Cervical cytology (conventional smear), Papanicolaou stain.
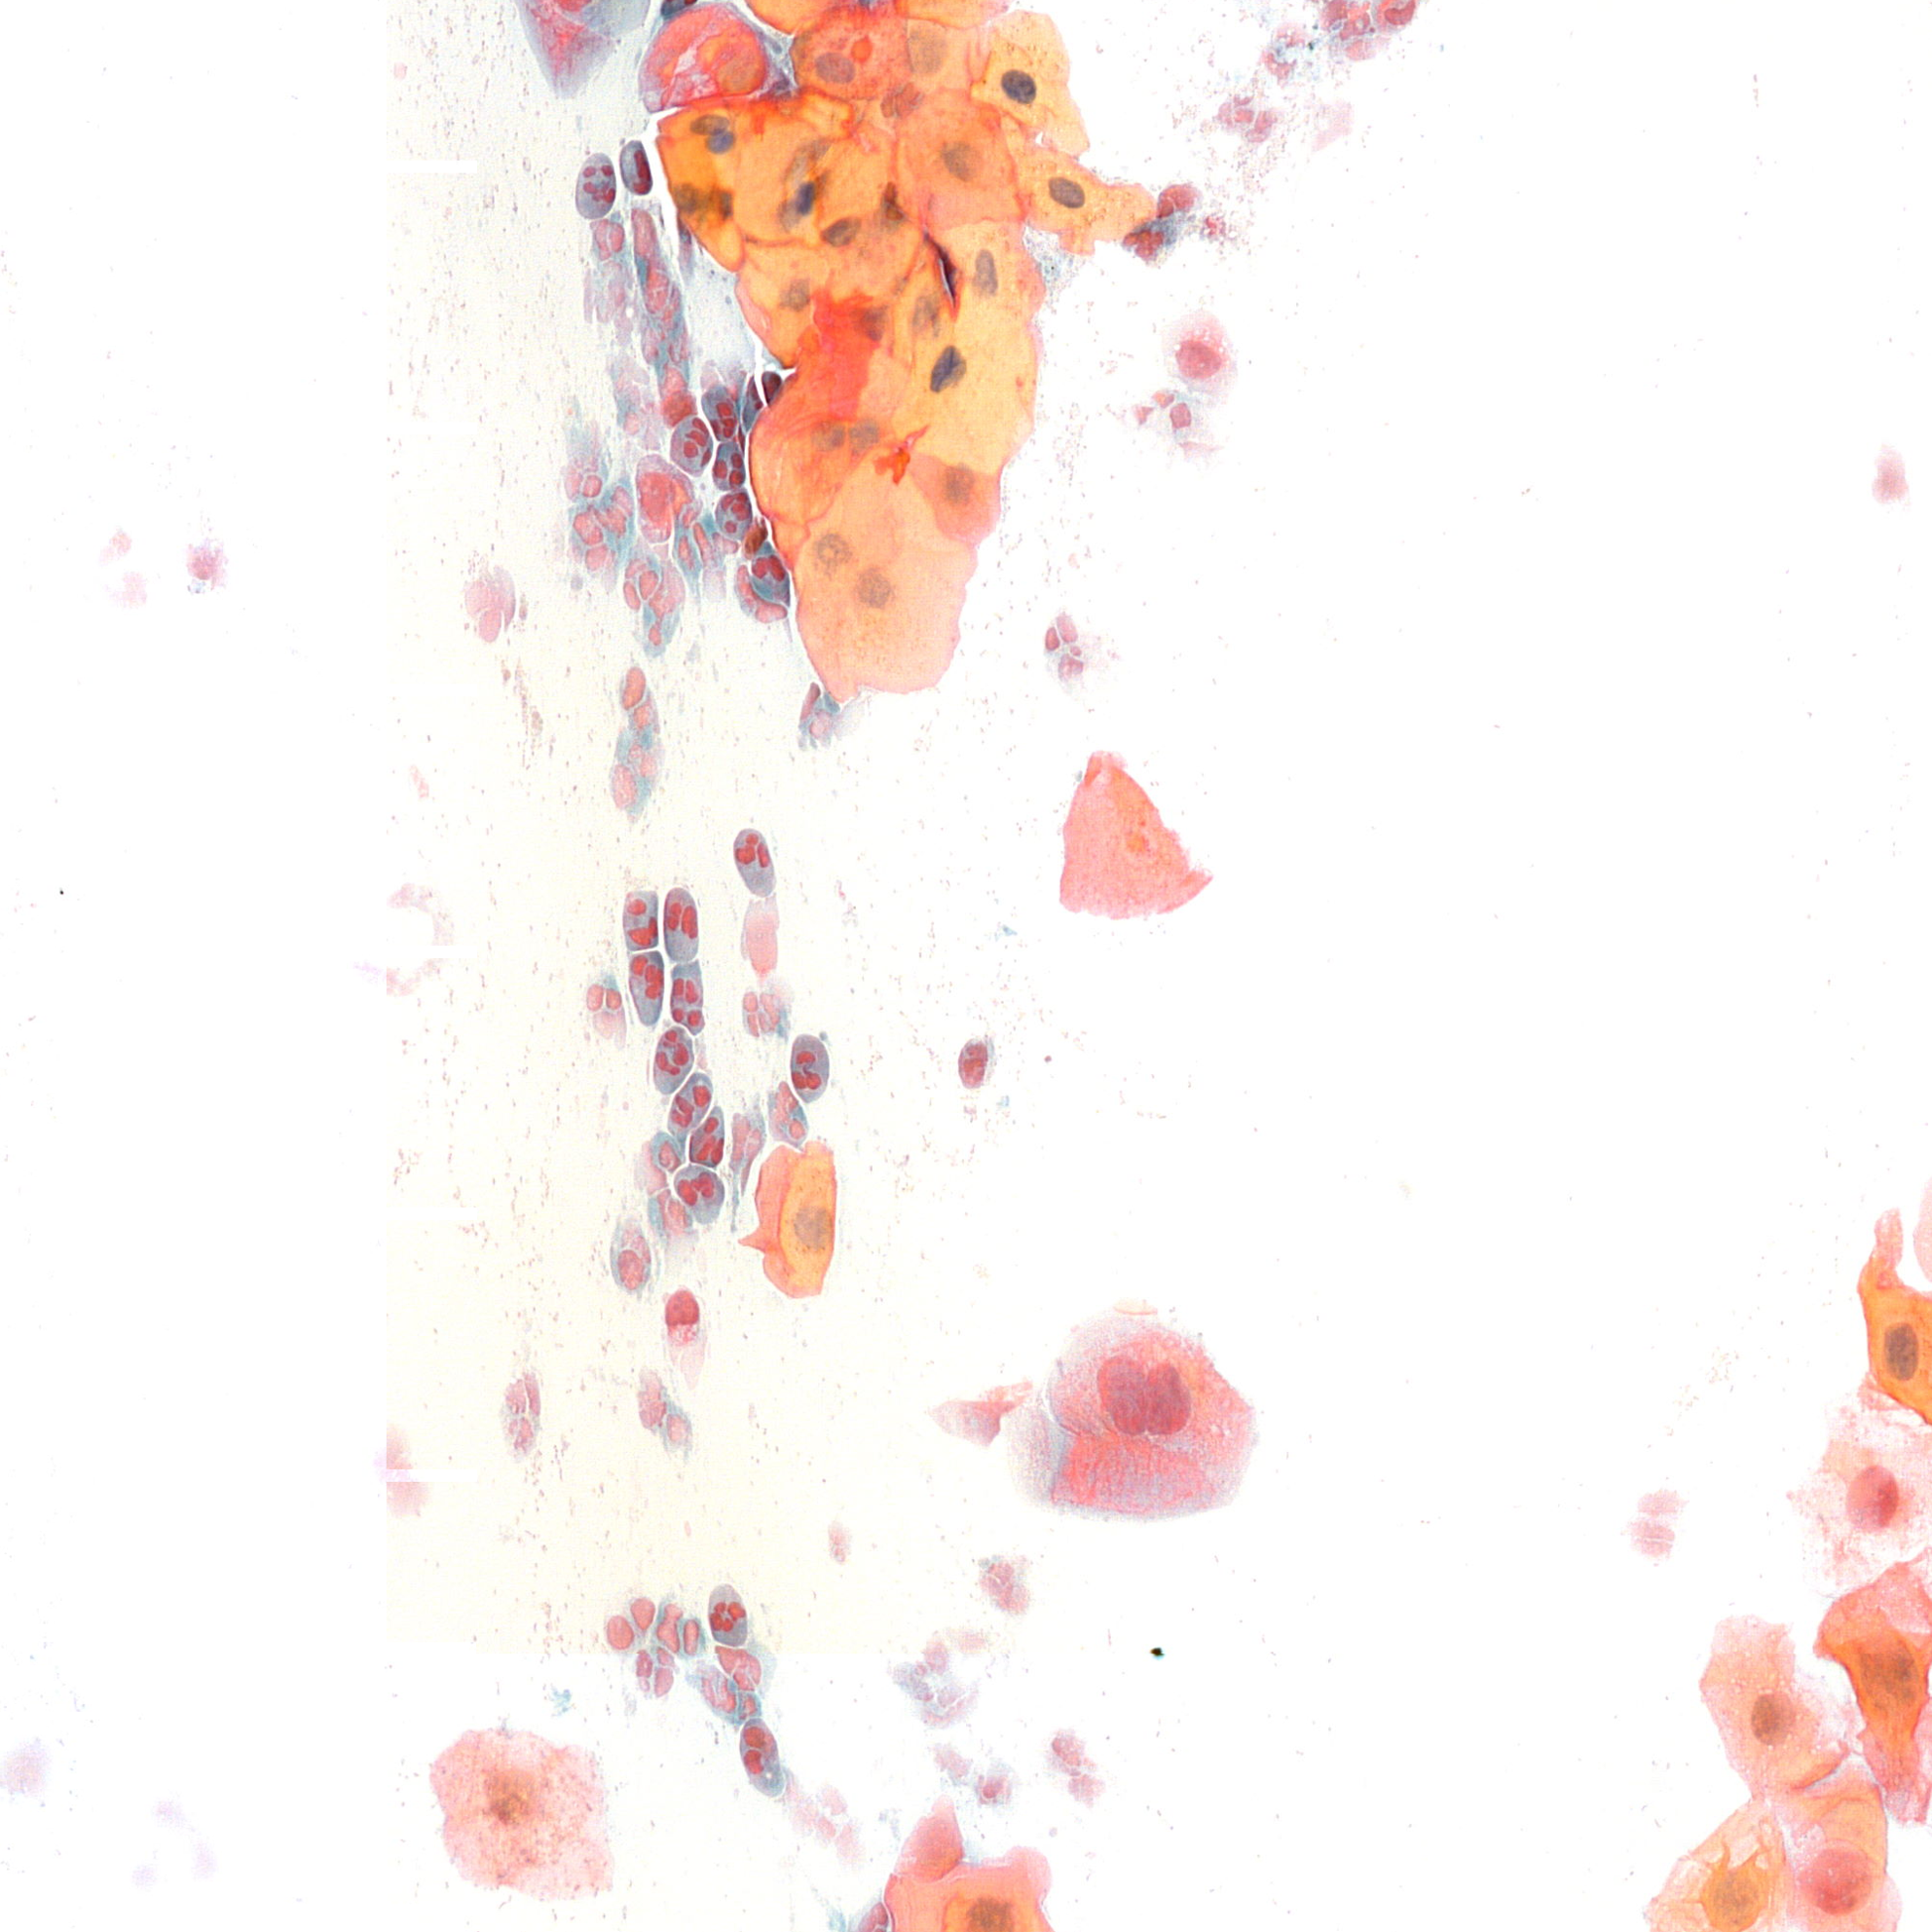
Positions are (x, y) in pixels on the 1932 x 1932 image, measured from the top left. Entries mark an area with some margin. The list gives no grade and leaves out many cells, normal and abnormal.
Normal cells (NILM) at (1128, 842)
Abnormal cells (epithelial cell abnormality) at (1155, 1411)
Normal cells (NILM) at (1881, 1660)
Normal cells (NILM) at (1763, 1698)